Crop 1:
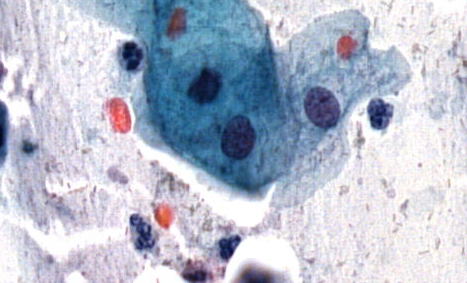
Papanicolaou-stained cervical smear.
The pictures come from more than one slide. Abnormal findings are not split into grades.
{"screening_result": "abnormal cells (epithelial cell abnormality)"}
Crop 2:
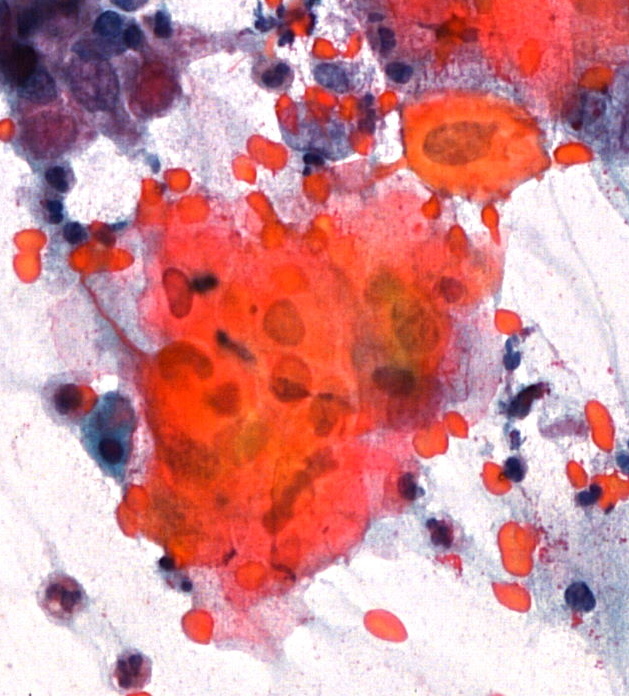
{"screening_result": "abnormal cells (epithelial cell abnormality)"}
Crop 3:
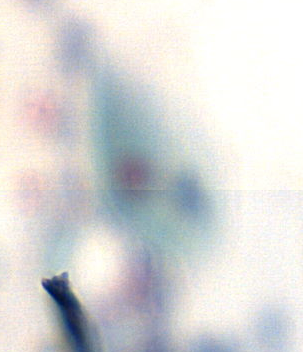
{"screening_result": "not interpretable"}
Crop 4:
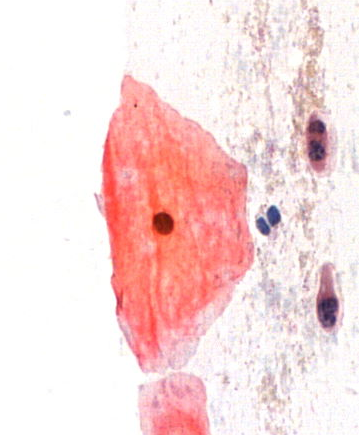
{"screening_result": "normal cells (NILM)"}
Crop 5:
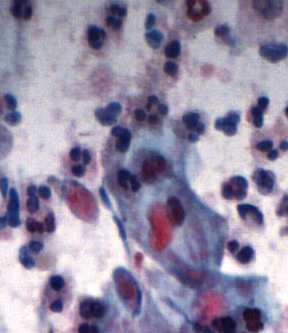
{"screening_result": "not interpretable"}